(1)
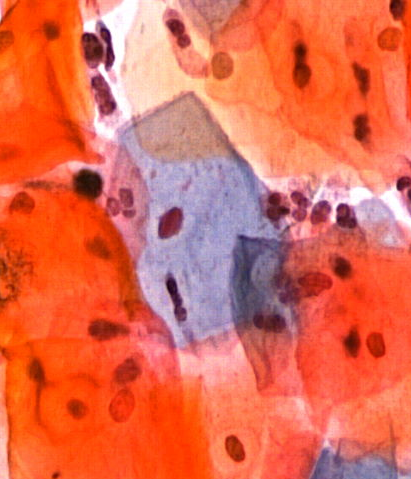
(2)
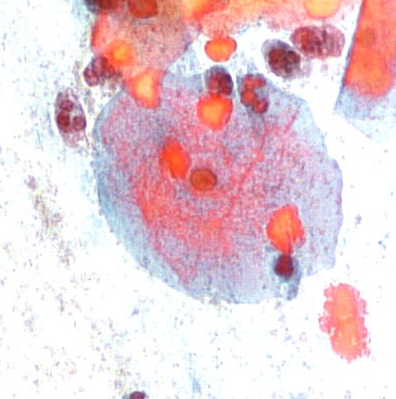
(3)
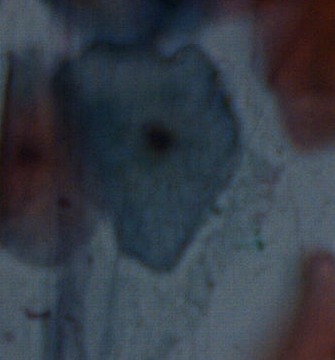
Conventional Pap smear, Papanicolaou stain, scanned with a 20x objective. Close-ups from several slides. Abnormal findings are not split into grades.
Image 1: no epithelial abnormality (NILM)
Image 2: no epithelial abnormality (NILM)
Image 3: unsuitable for assessment